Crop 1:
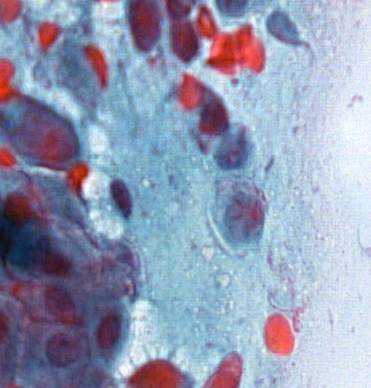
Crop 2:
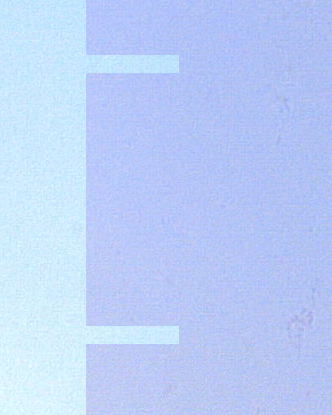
Conventional Pap smear, Papanicolaou stain, scanned with a 20x objective.
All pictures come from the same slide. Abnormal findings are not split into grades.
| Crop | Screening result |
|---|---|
| 1 | normal cells (NILM) |
| 2 | not suitable for evaluation |